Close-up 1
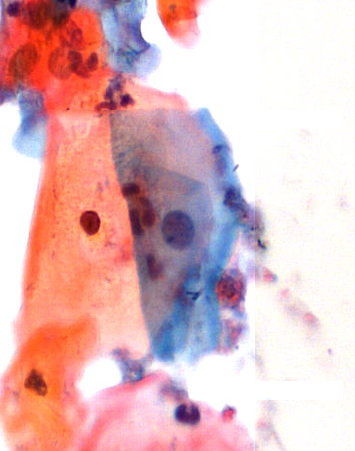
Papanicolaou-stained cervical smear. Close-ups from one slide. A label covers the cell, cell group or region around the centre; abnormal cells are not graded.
Classified as negative for intraepithelial lesion or malignancy (NILM).
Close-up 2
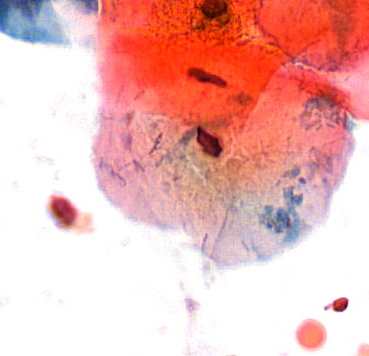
Classified as negative for intraepithelial lesion or malignancy (NILM).